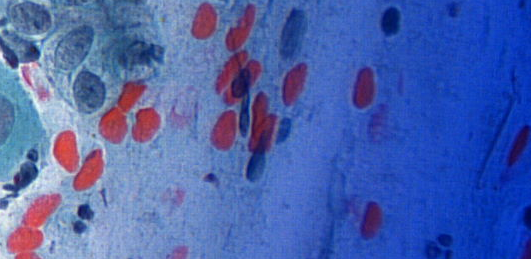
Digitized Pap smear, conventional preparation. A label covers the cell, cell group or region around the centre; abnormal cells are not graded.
Screening result: unsuitable for assessment